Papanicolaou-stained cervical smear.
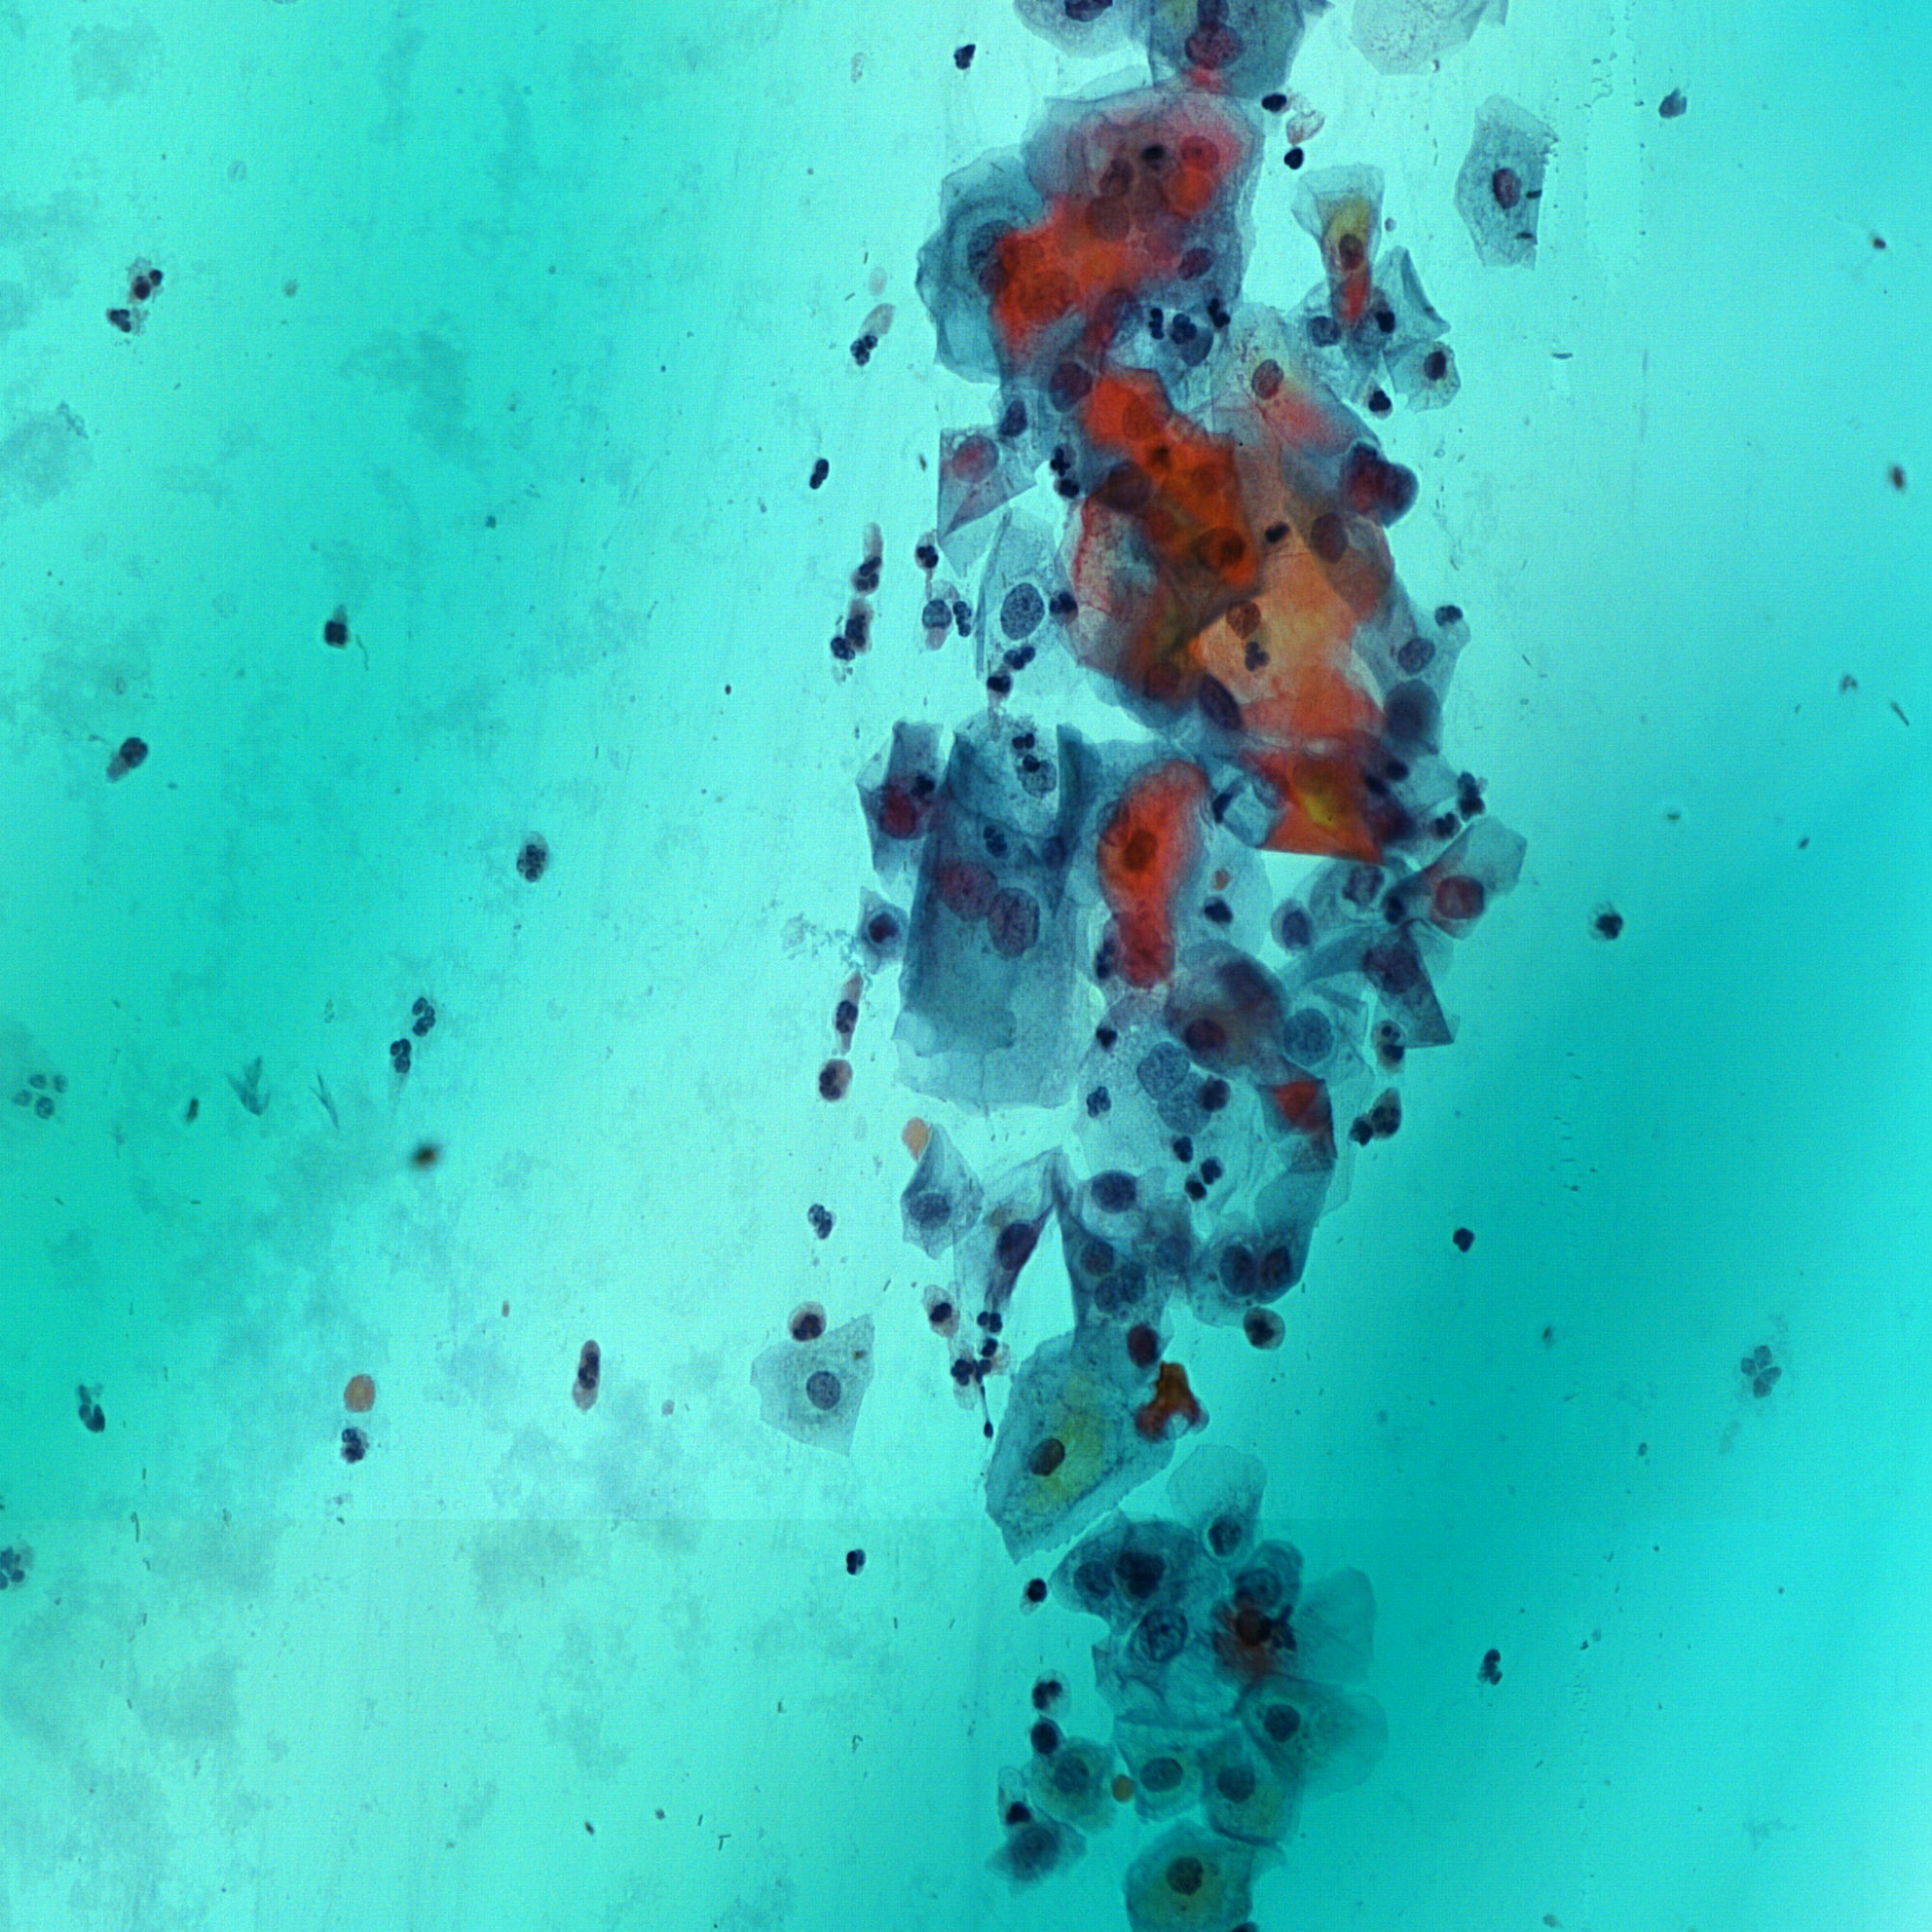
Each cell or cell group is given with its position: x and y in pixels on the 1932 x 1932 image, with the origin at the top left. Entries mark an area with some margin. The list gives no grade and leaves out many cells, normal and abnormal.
Abnormal epithelial cells: x=1484, y=952
Negative for intraepithelial lesion or malignancy (NILM): x=1139, y=265
Not interpretable: x=333, y=632; x=567, y=656